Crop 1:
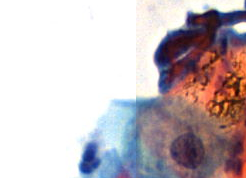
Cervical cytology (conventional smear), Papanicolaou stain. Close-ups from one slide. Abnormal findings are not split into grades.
Interpretation: no epithelial abnormality (NILM).
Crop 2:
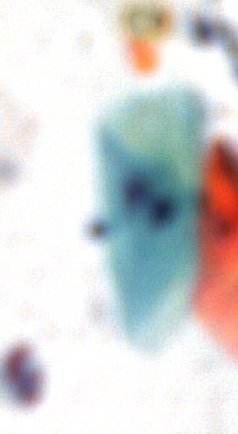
Seen here: unsuitable for assessment.
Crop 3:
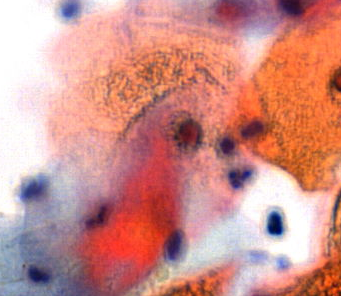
Read as unsuitable for assessment.
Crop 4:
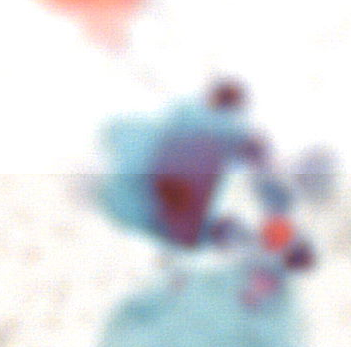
Interpretation: unsuitable for assessment.
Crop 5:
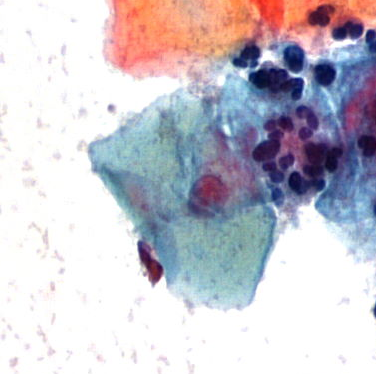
Interpretation: no epithelial abnormality (NILM).
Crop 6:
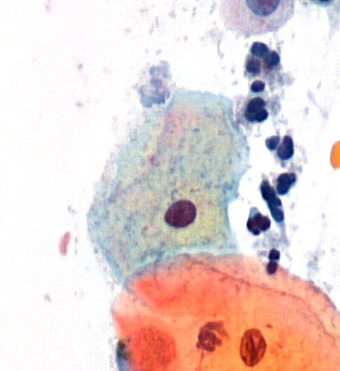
No epithelial abnormality (NILM).